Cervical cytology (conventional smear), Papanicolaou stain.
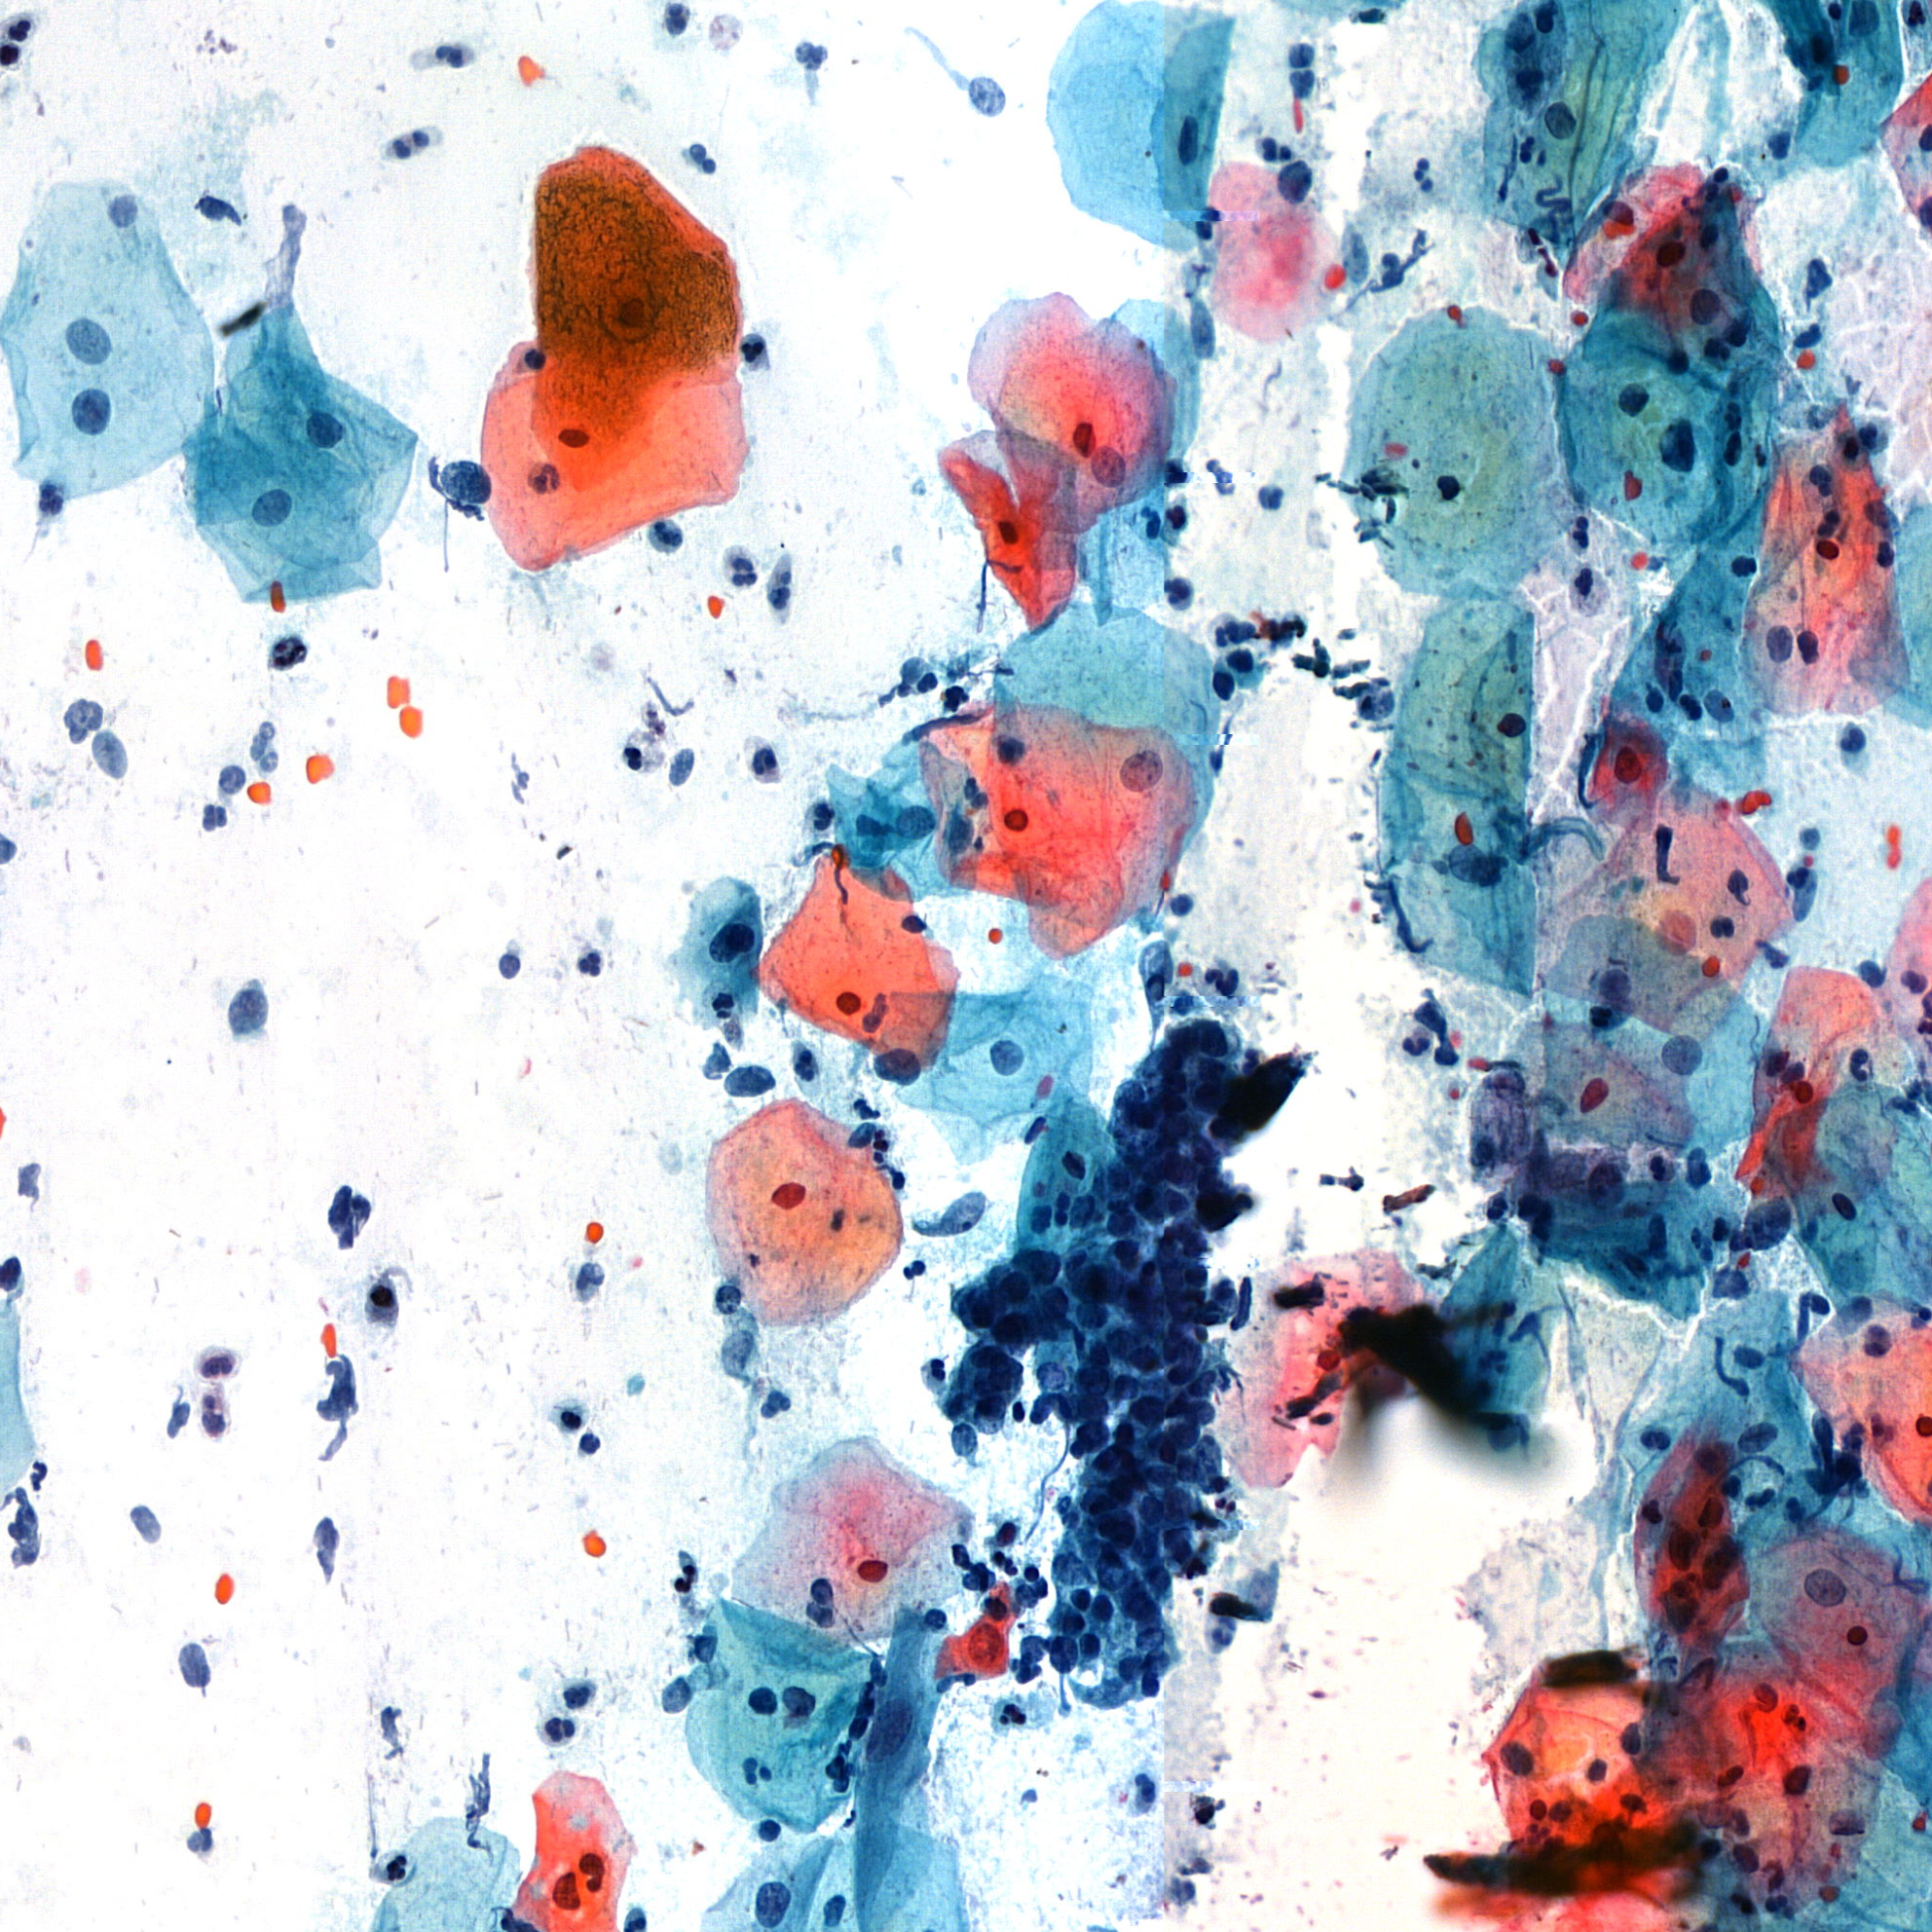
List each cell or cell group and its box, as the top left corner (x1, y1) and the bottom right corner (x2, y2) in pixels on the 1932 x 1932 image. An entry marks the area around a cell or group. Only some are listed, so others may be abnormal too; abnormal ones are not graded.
Negative for intraepithelial lesion or malignancy (NILM): x1=735, y1=641, x2=1078, y2=995; x1=1687, y1=999, x2=1932, y2=1405; x1=1541, y1=1214, x2=1914, y2=1590